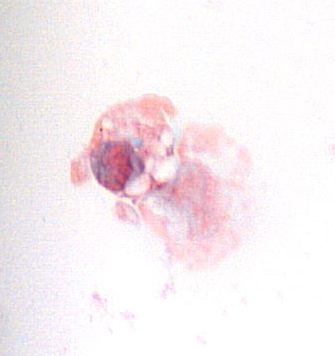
Papanicolaou-stained cervical smear.
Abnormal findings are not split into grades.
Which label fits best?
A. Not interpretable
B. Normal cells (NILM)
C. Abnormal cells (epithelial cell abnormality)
A. Not interpretable